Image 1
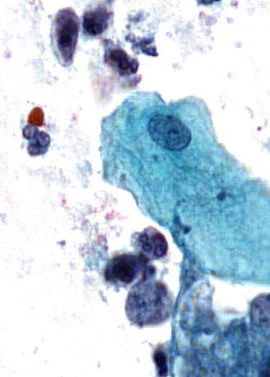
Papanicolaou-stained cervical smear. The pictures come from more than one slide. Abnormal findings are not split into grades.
Read as no epithelial abnormality (NILM).
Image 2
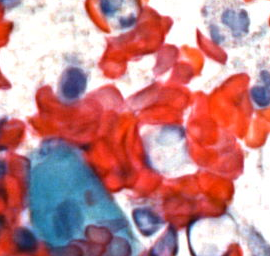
Interpretation: no epithelial abnormality (NILM).
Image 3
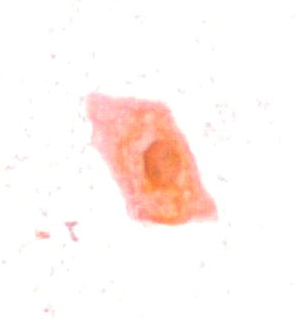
Read as no epithelial abnormality (NILM).
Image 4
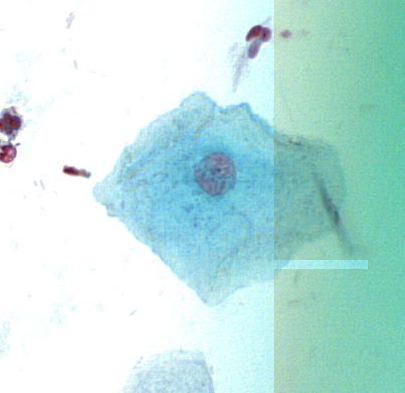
Classified as no epithelial abnormality (NILM).